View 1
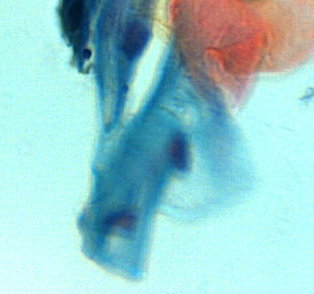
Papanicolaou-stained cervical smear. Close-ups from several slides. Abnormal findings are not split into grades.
Seen here: not interpretable.
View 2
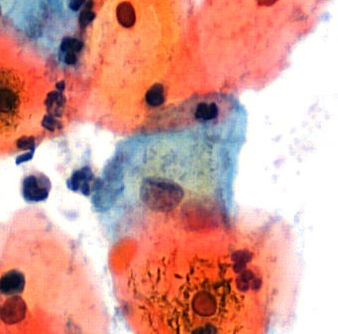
Interpretation: normal, NILM.